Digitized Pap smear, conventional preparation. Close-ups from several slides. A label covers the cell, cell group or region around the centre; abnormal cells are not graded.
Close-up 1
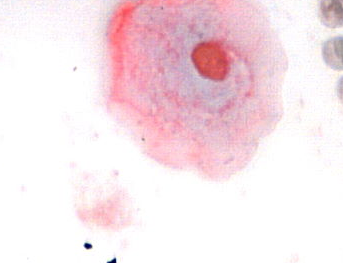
Screening result: normal, NILM
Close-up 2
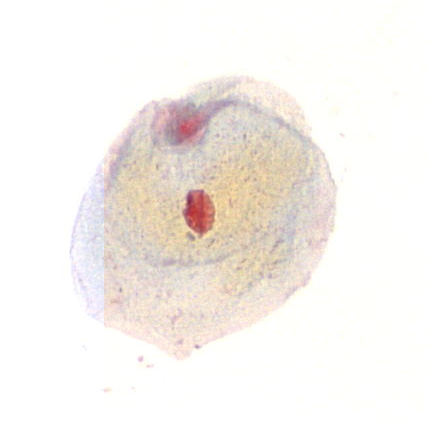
Screening result: normal, NILM